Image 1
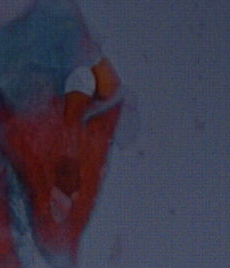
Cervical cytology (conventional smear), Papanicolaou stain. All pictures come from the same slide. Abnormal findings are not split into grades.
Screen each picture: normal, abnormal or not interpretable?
Negative for intraepithelial lesion or malignancy (NILM).
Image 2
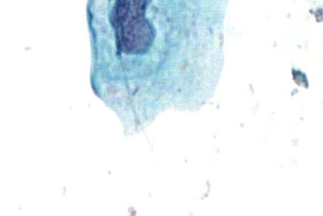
Interpretation: epithelial cell abnormality.
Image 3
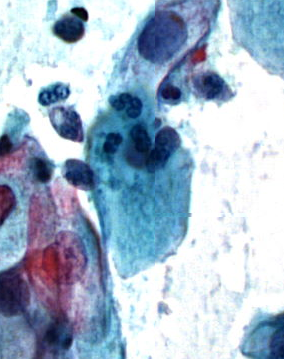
Epithelial cell abnormality.
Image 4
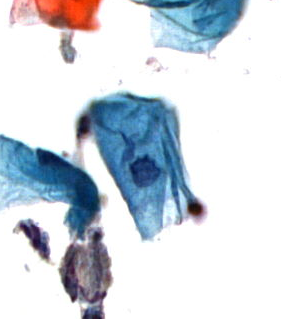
Classified as negative for intraepithelial lesion or malignancy (NILM).
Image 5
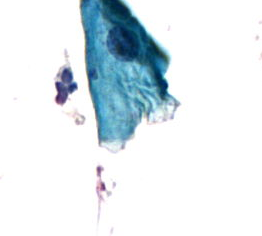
Classified as negative for intraepithelial lesion or malignancy (NILM).
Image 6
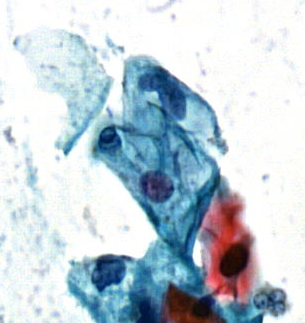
Epithelial cell abnormality.